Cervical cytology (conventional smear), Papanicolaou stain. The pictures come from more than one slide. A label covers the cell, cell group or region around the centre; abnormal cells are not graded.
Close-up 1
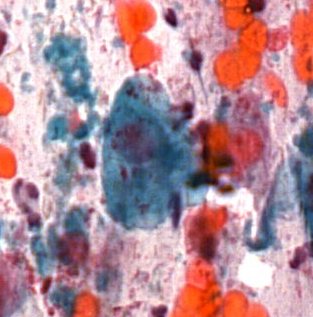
Seen here: epithelial cell abnormality.
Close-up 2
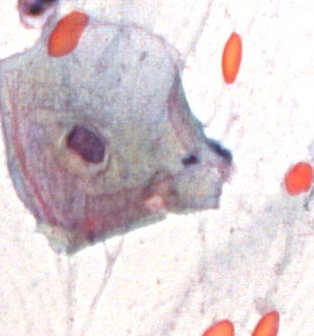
Seen here: normal, NILM.
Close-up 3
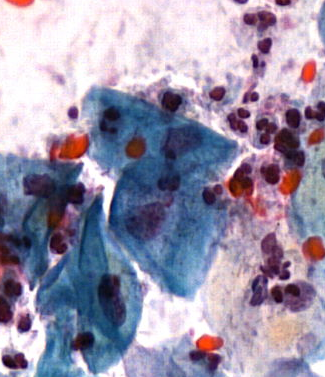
Classified as epithelial cell abnormality.
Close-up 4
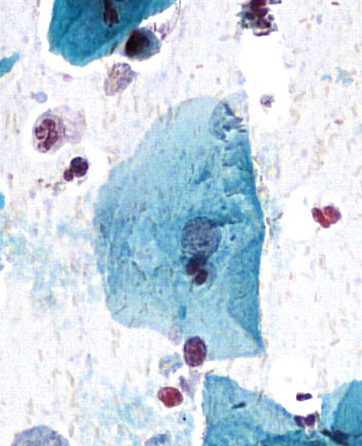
Interpretation: normal, NILM.
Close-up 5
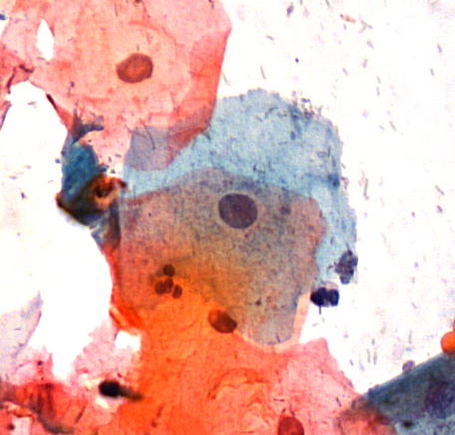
Interpretation: normal, NILM.
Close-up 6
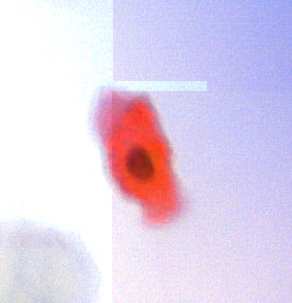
Read as unsuitable for assessment.